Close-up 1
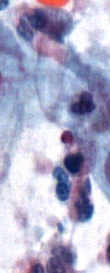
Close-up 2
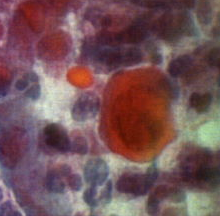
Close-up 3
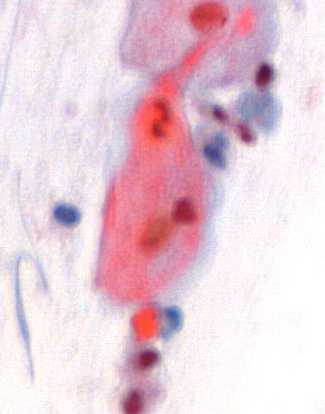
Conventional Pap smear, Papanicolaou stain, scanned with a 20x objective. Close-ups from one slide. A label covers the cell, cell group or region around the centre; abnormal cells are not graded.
Close-up 1: unsuitable for assessment
Close-up 2: epithelial cell abnormality
Close-up 3: unsuitable for assessment